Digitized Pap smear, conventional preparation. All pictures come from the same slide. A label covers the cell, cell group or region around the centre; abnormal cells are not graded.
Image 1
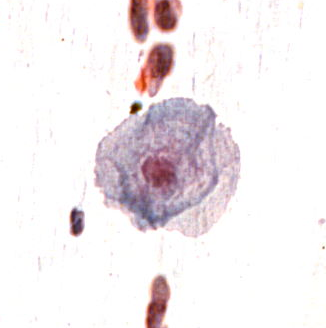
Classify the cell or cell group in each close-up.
Interpretation: normal cells (NILM).
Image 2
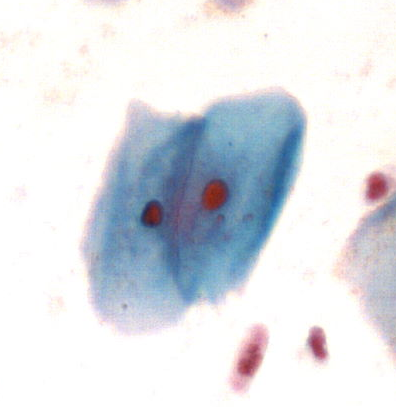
Normal cells (NILM).
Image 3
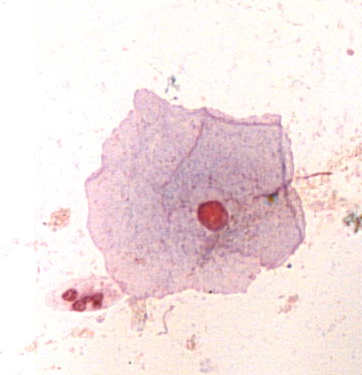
Read as normal cells (NILM).